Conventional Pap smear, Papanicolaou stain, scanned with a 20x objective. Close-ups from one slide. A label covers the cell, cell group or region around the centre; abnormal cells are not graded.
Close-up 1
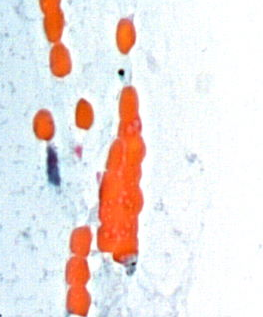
Seen here: not suitable for evaluation.
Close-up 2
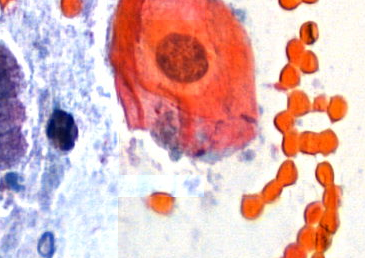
Seen here: epithelial cell abnormality.
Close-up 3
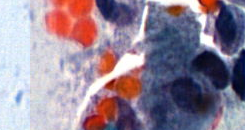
Interpretation: epithelial cell abnormality.
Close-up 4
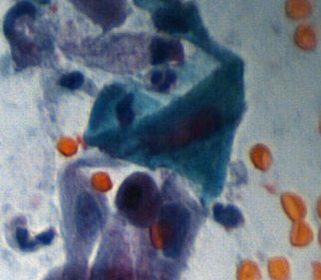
Epithelial cell abnormality.
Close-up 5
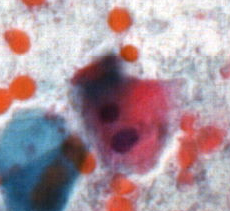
Classified as normal, NILM.